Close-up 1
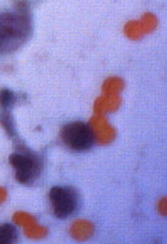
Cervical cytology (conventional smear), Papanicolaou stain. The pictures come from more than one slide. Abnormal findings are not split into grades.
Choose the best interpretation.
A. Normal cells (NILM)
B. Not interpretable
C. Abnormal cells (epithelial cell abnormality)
B. Not interpretable
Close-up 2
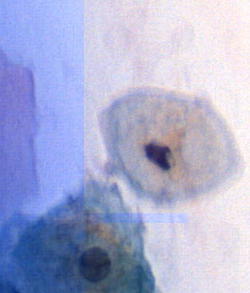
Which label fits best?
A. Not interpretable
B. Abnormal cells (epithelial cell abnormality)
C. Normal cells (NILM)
C. Normal cells (NILM)